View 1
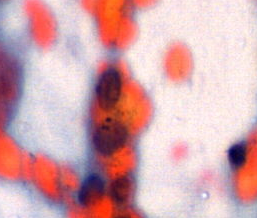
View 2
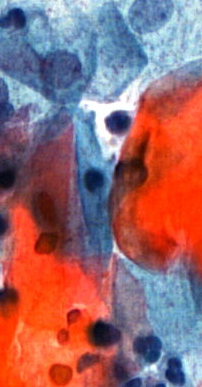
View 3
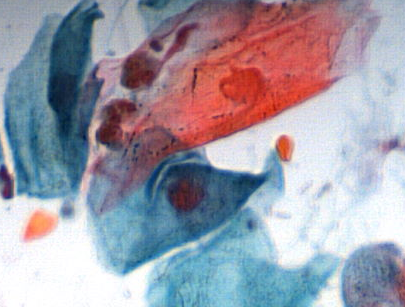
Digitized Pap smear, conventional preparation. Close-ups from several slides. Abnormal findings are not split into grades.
{"view_1": "abnormal cells (epithelial cell abnormality)", "view_2": "normal cells (NILM)", "view_3": "normal cells (NILM)"}